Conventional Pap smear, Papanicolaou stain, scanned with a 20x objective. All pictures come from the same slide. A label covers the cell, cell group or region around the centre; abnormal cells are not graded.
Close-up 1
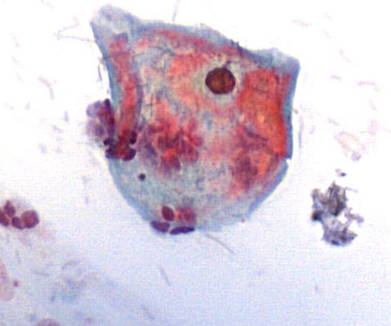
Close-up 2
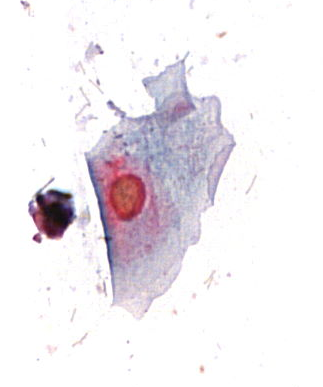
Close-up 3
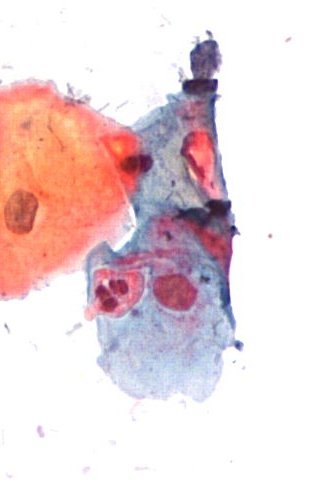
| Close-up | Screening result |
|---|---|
| 1 | no epithelial abnormality (NILM) |
| 2 | no epithelial abnormality (NILM) |
| 3 | no epithelial abnormality (NILM) |